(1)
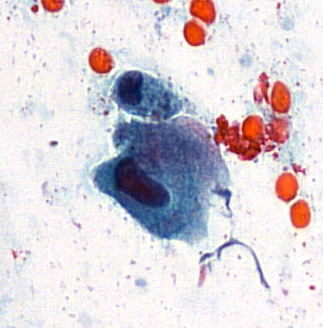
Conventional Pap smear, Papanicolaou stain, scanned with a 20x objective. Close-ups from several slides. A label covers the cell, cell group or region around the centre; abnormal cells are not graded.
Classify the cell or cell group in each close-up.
Classified as abnormal epithelial cells.
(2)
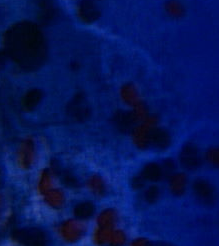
Interpretation: not suitable for evaluation.